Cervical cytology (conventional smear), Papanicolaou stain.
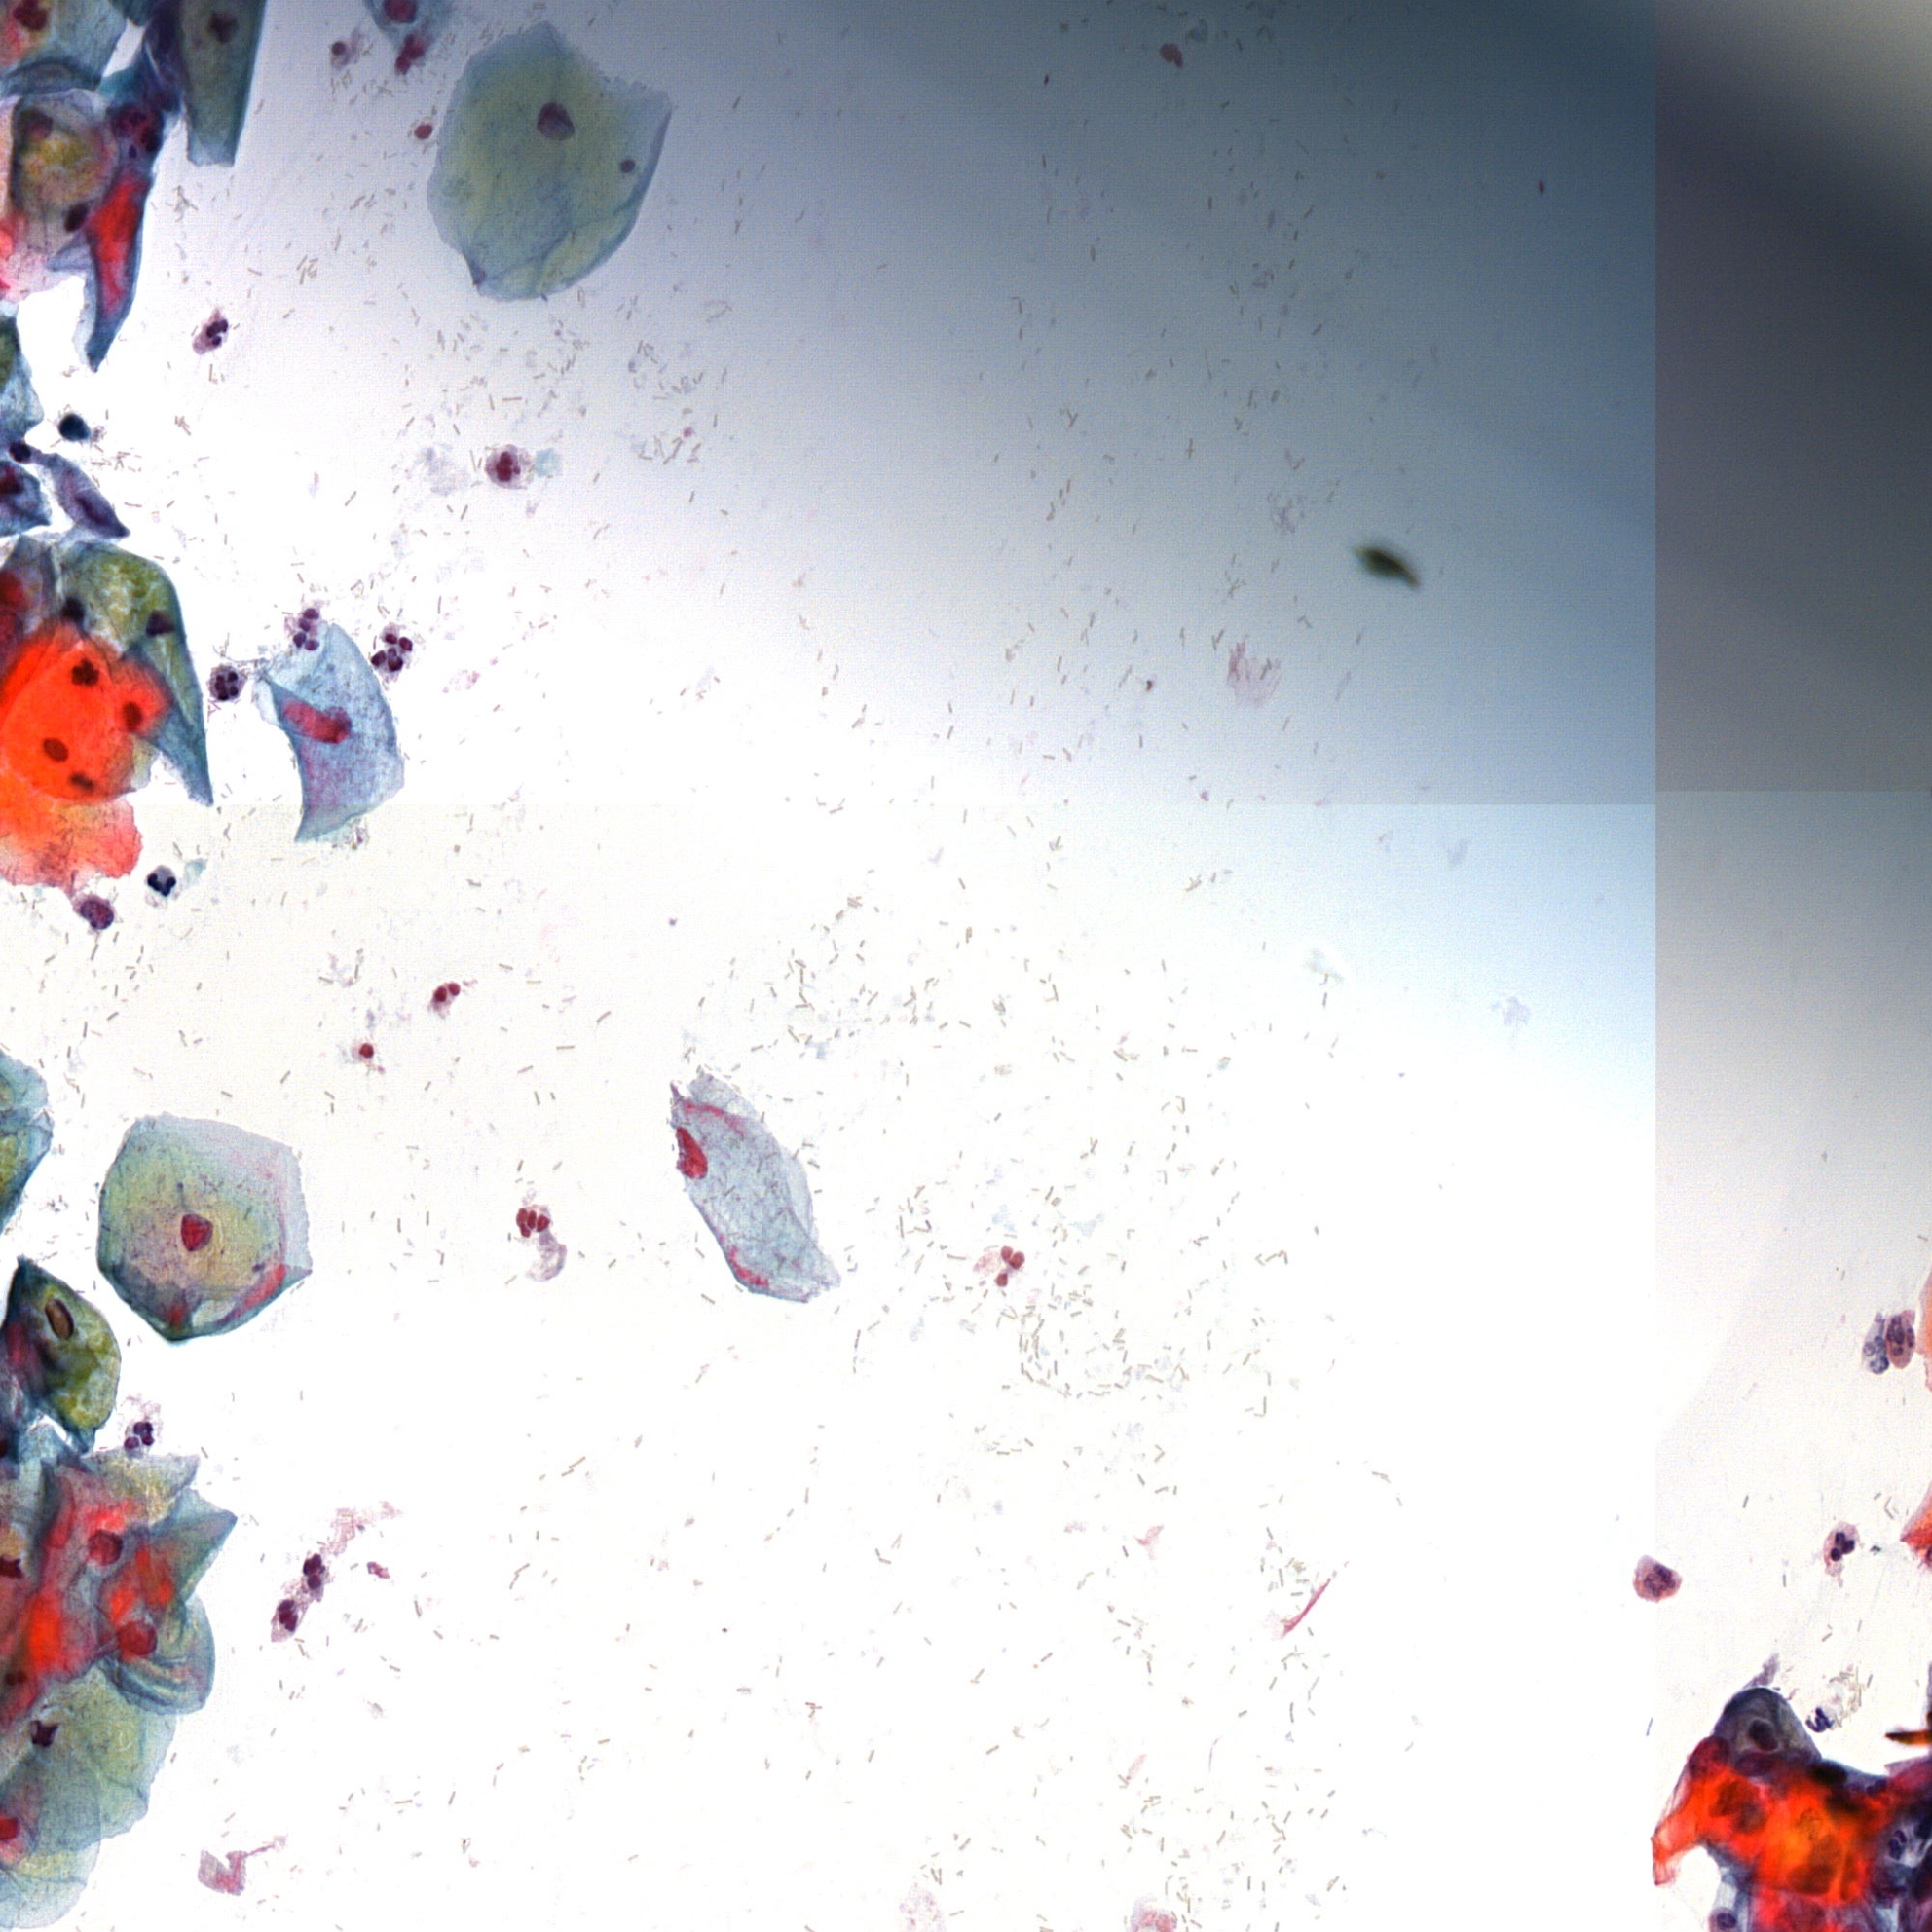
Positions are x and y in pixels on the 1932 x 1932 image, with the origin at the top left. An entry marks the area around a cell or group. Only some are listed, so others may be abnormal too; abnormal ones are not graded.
1. Normal cells (NILM): x=56, y=28
2. Normal cells (NILM): x=324, y=723
3. Not interpretable: x=16, y=1106
4. Normal cells (NILM): x=760, y=1199
5. Normal cells (NILM): x=192, y=1226
6. Normal cells (NILM): x=39, y=1662
7. Epithelial cell abnormality: x=1764, y=1845